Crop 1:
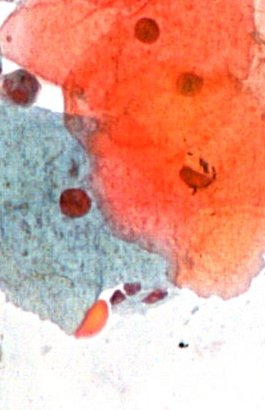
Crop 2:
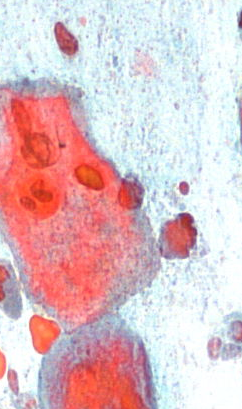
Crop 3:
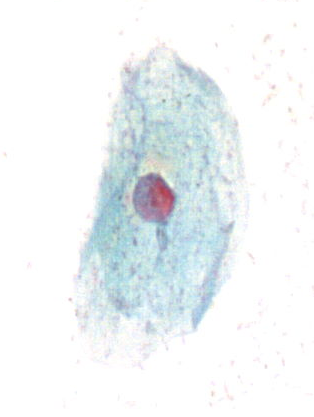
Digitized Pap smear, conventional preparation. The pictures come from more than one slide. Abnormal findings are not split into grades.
Crop 1: normal, NILM
Crop 2: normal, NILM
Crop 3: normal, NILM